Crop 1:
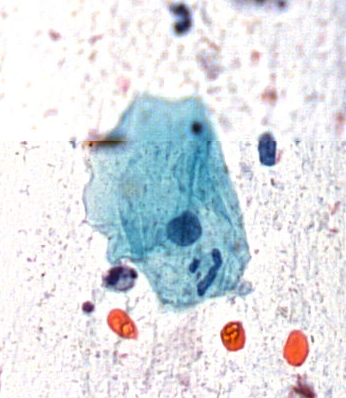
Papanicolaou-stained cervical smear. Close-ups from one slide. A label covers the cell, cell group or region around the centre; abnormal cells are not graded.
Seen here: negative for intraepithelial lesion or malignancy (NILM).
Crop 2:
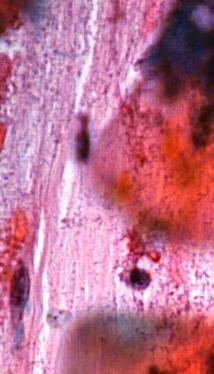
Read as unsuitable for assessment.
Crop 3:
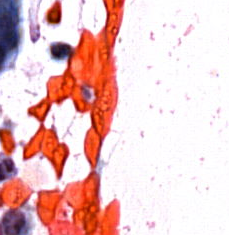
Classified as unsuitable for assessment.
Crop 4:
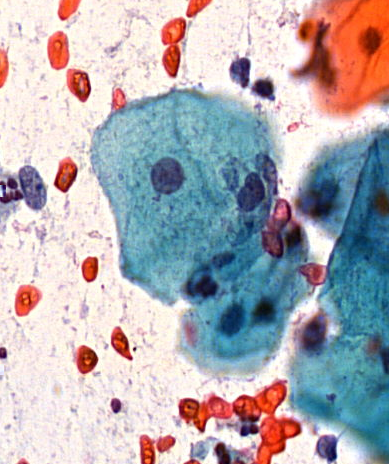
Negative for intraepithelial lesion or malignancy (NILM).
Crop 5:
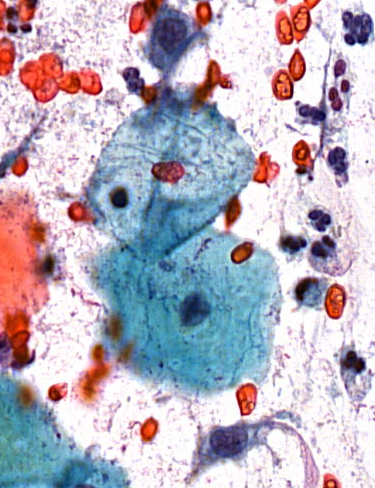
Interpretation: negative for intraepithelial lesion or malignancy (NILM).